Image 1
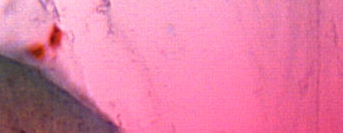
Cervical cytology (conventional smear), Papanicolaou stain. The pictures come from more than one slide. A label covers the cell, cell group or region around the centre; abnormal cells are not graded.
Screening result: not interpretable
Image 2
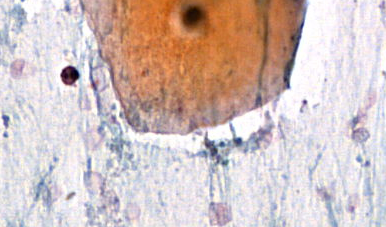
Screening result: not interpretable
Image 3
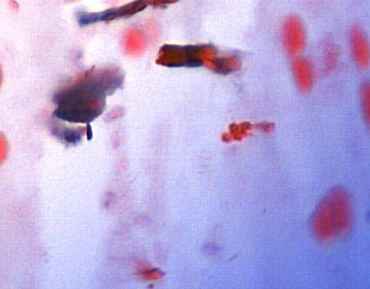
Screening result: not interpretable
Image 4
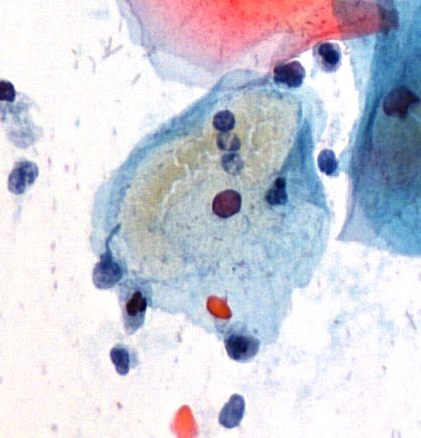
Screening result: normal cells (NILM)
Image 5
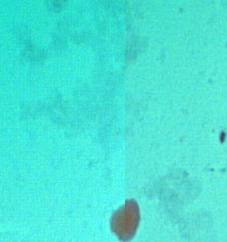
Screening result: not interpretable
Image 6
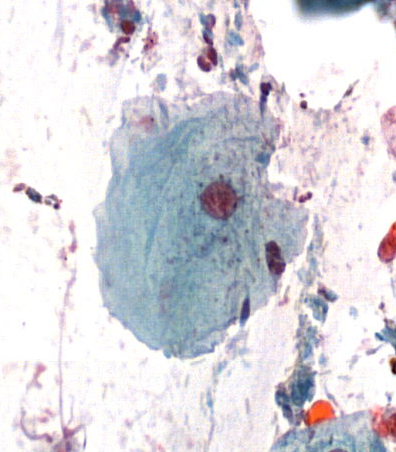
Screening result: normal cells (NILM)